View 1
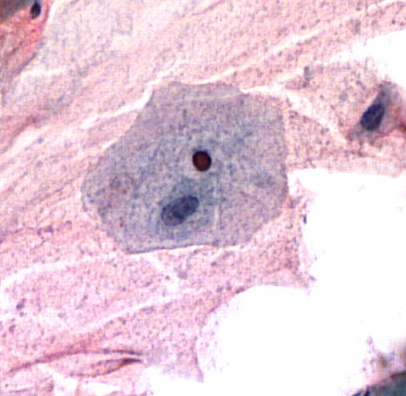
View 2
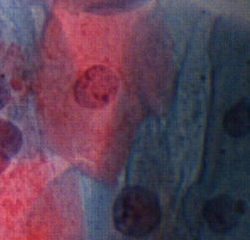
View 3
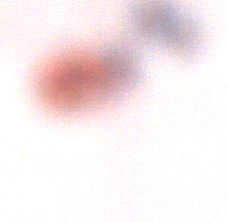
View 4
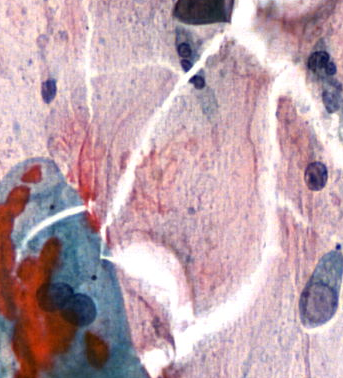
Digitized Pap smear, conventional preparation.
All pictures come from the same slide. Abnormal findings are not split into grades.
View 1: normal, NILM
View 2: epithelial cell abnormality
View 3: not suitable for evaluation
View 4: normal, NILM